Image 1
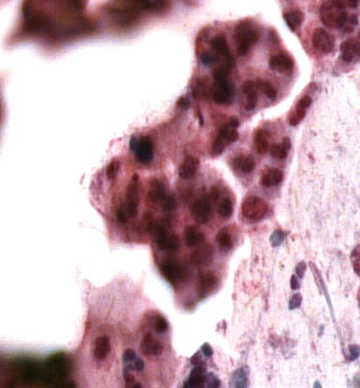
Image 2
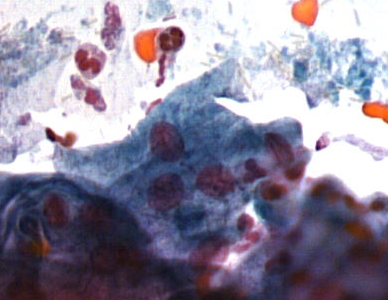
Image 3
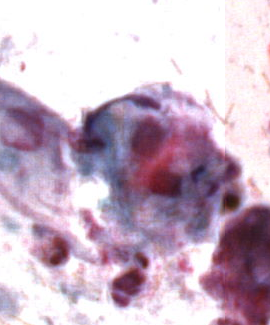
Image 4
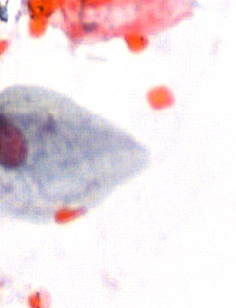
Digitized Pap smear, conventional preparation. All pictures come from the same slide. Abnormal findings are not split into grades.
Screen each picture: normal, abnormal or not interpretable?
Image 1: unsuitable for assessment
Image 2: unsuitable for assessment
Image 3: unsuitable for assessment
Image 4: unsuitable for assessment